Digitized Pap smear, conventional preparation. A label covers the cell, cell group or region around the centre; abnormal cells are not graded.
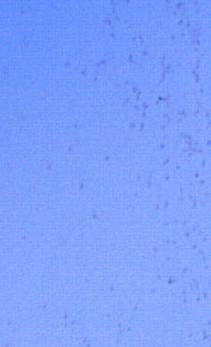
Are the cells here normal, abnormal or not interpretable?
Classified as not interpretable.